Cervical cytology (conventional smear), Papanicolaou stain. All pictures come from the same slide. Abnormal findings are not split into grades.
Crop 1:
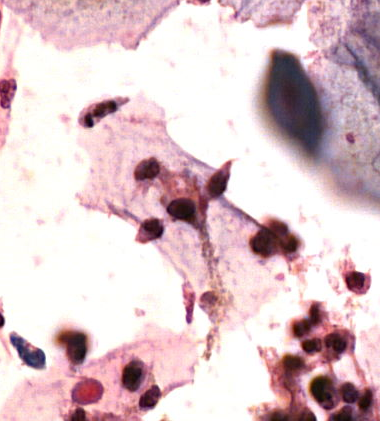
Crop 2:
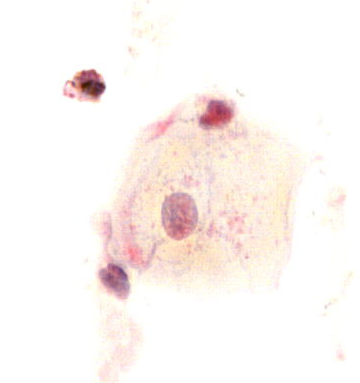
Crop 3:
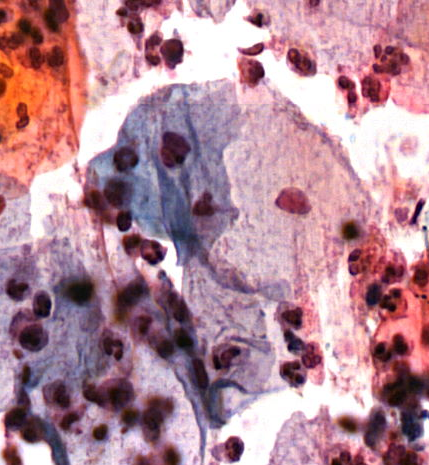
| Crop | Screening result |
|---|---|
| 1 | normal cells (NILM) |
| 2 | normal cells (NILM) |
| 3 | normal cells (NILM) |